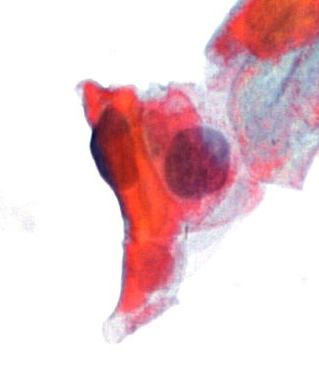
Digitized Pap smear, conventional preparation.
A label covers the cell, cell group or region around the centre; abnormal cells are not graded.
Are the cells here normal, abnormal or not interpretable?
Read as abnormal cells (epithelial cell abnormality).